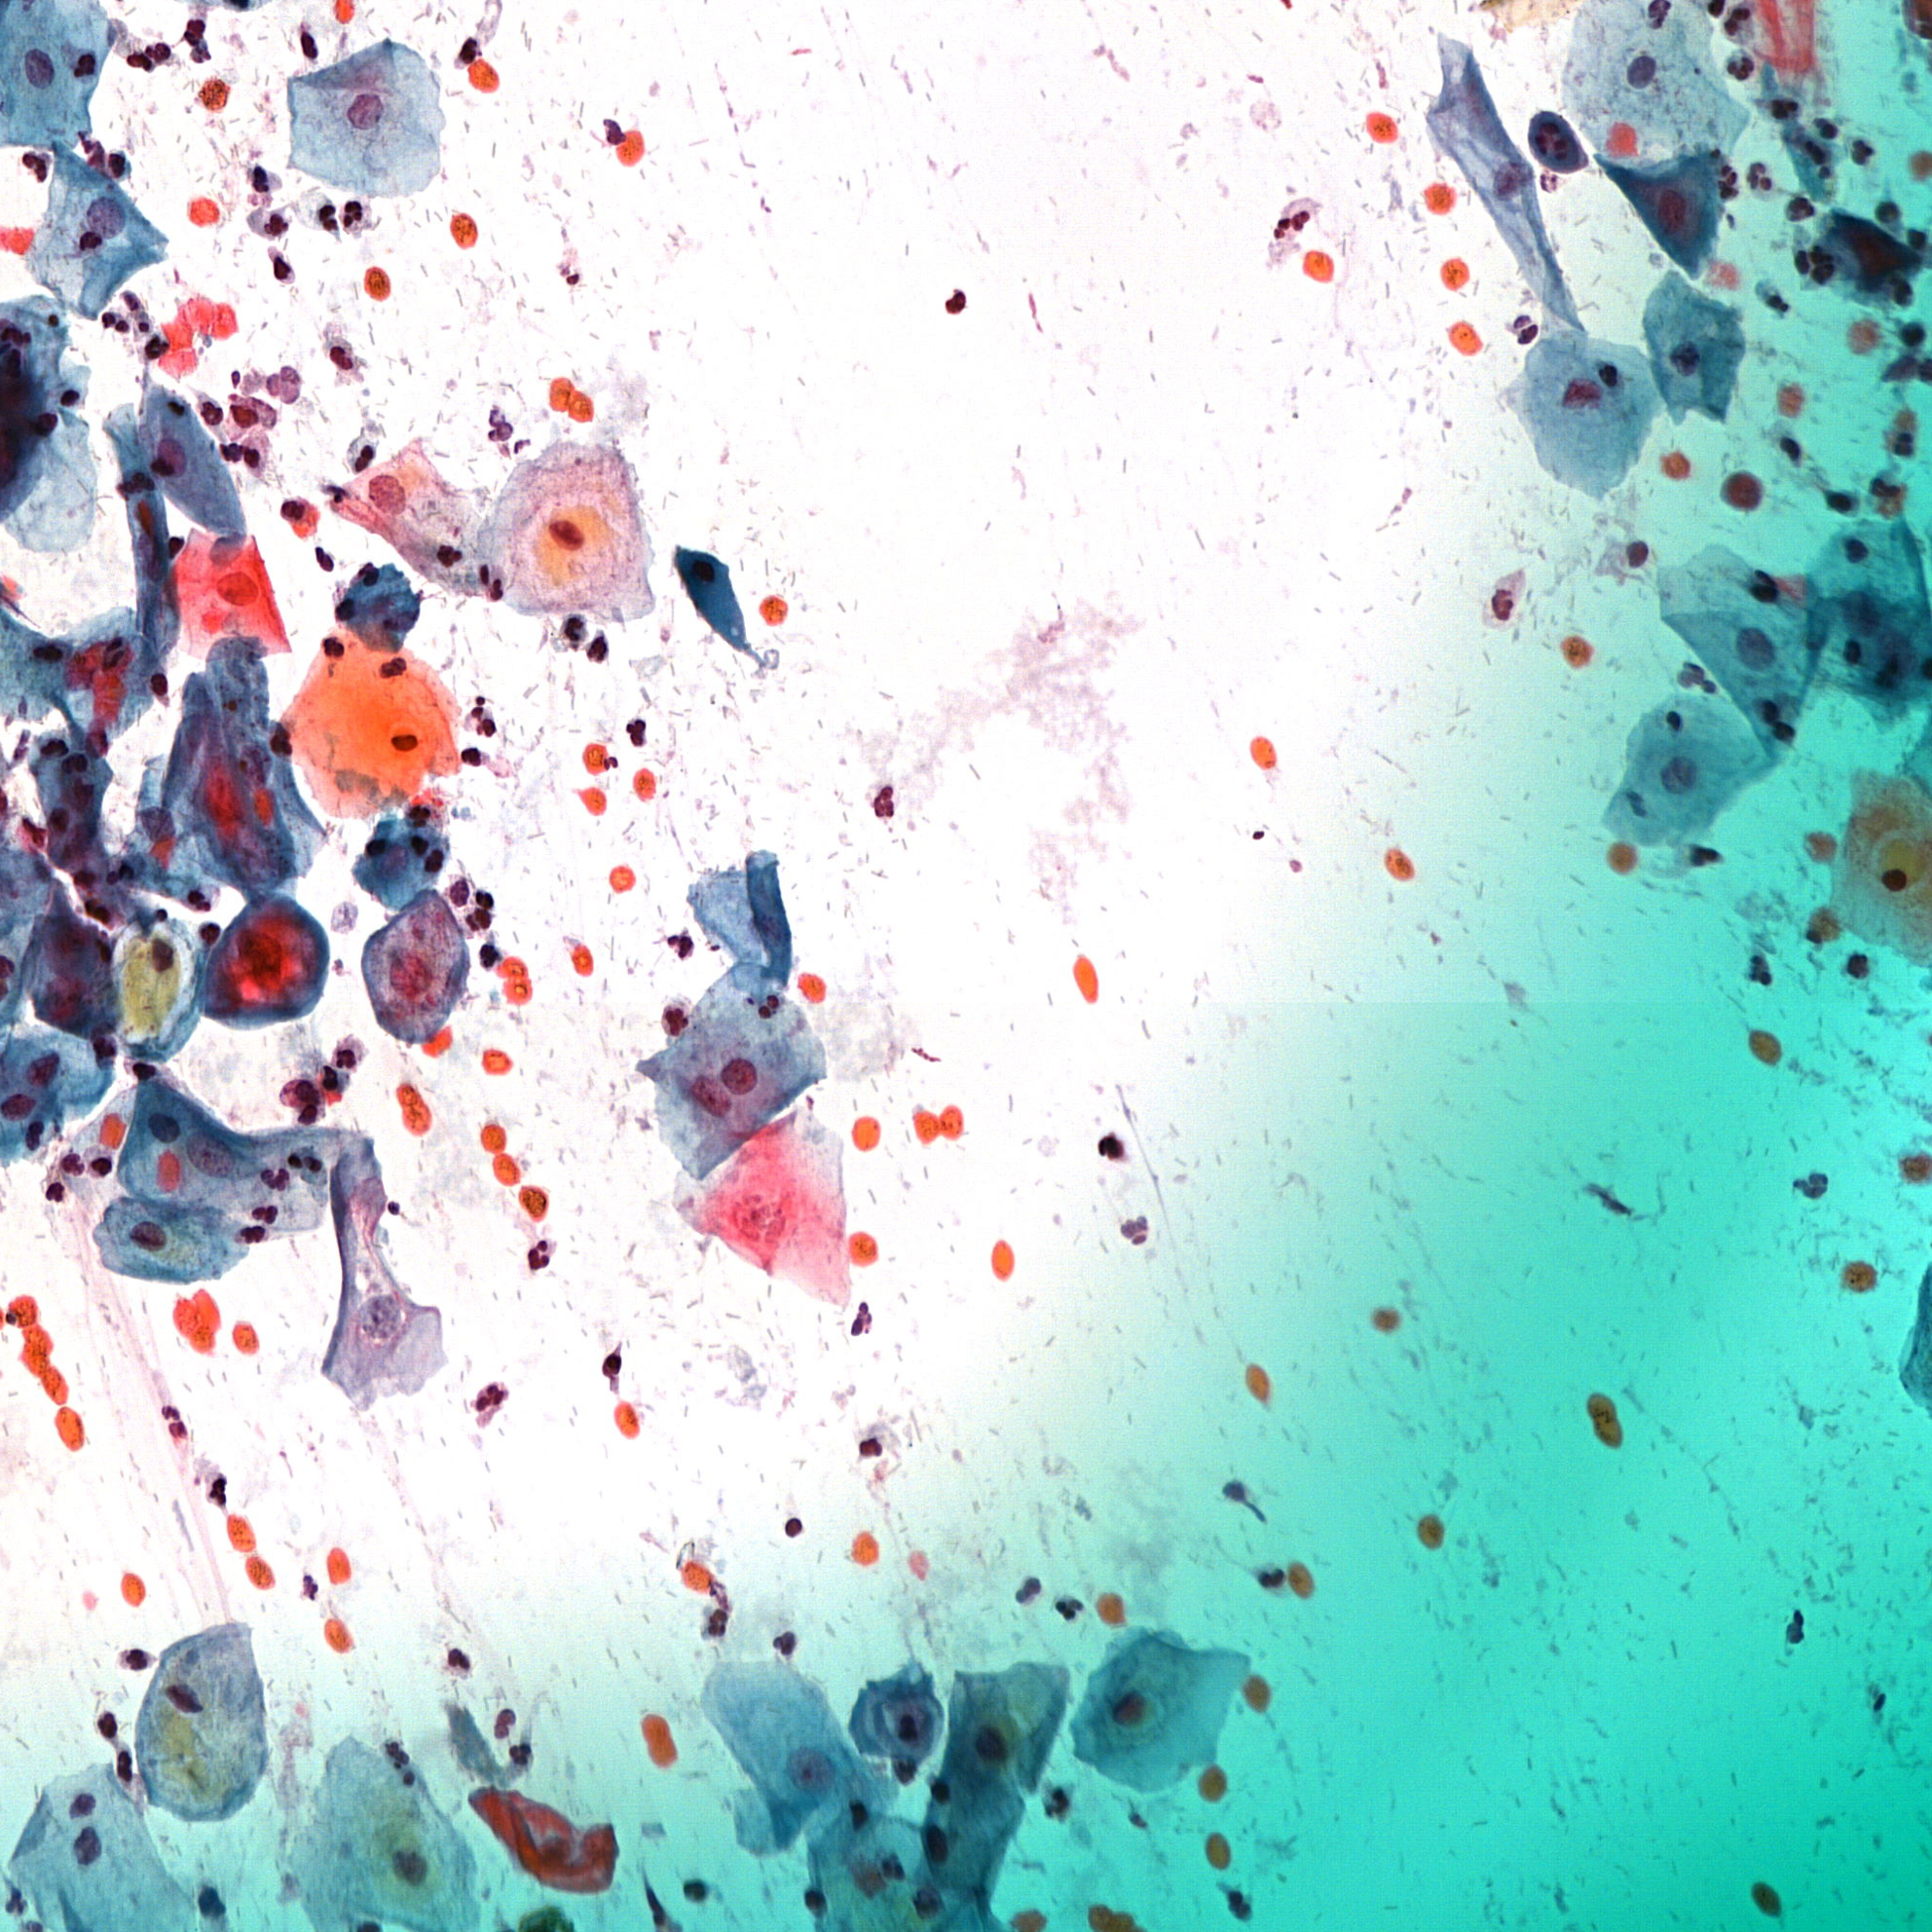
Conventional Pap smear, Papanicolaou stain, scanned with a 20x objective.
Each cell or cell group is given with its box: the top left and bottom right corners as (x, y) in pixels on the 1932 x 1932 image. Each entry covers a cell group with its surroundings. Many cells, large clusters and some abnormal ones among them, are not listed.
1. Normal, NILM: (372, 357), (740, 703)
2. Abnormal epithelial cells: (48, 568), (402, 988)
3. Abnormal epithelial cells: (281, 790), (559, 1129)
4. Normal, NILM: (43, 1534), (360, 1909)